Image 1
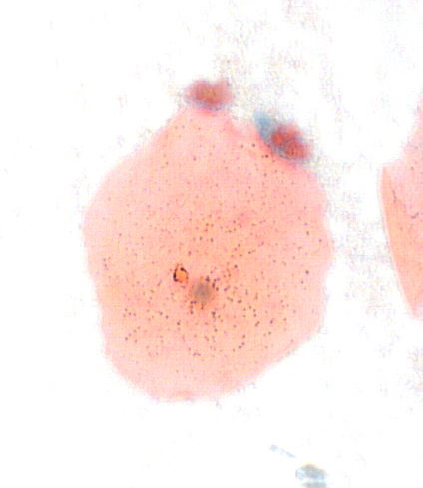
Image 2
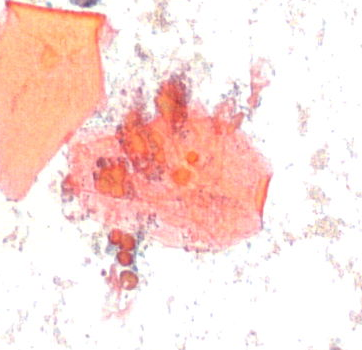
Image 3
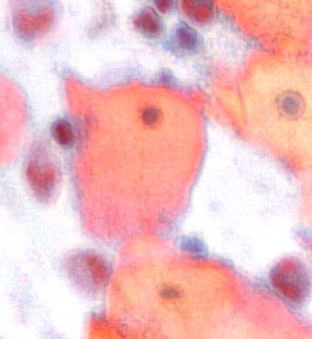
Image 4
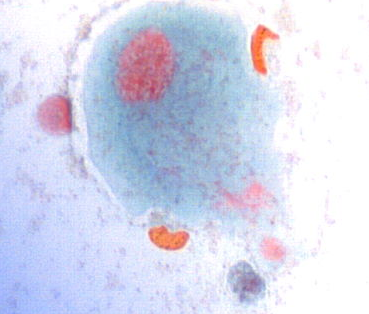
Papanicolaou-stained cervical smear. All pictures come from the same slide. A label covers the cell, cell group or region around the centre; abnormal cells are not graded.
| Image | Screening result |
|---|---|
| 1 | not interpretable |
| 2 | negative for intraepithelial lesion or malignancy (NILM) |
| 3 | not interpretable |
| 4 | not interpretable |